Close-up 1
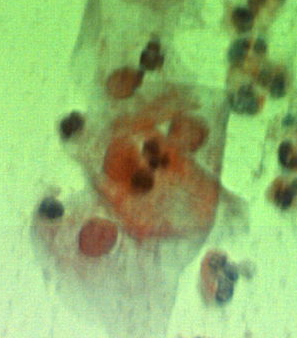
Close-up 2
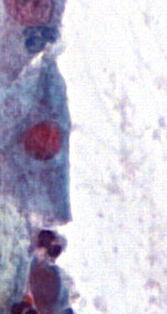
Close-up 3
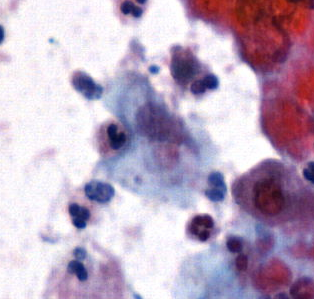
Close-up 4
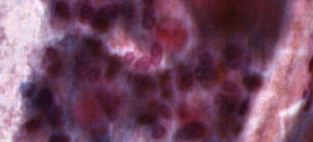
Digitized Pap smear, conventional preparation.
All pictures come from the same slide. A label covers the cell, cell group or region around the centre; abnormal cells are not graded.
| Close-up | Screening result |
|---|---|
| 1 | not suitable for evaluation |
| 2 | not suitable for evaluation |
| 3 | not suitable for evaluation |
| 4 | not suitable for evaluation |